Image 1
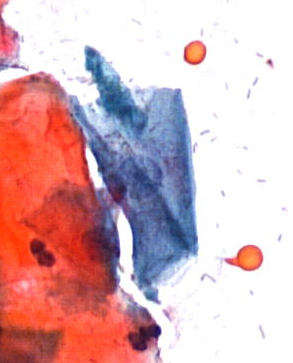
Conventional Pap smear, Papanicolaou stain, scanned with a 20x objective.
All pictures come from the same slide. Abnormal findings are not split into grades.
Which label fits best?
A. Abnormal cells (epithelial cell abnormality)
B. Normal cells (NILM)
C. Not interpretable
B. Normal cells (NILM)
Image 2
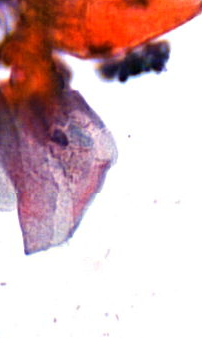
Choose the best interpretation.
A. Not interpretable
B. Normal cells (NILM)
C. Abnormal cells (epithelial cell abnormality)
A. Not interpretable
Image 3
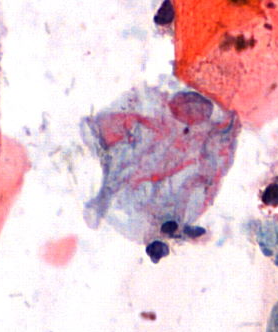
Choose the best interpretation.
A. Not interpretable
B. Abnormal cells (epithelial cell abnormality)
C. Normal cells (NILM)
C. Normal cells (NILM)